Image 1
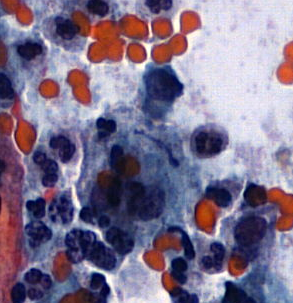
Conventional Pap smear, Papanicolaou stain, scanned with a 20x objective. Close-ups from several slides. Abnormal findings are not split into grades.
{"screening_result": "not interpretable"}
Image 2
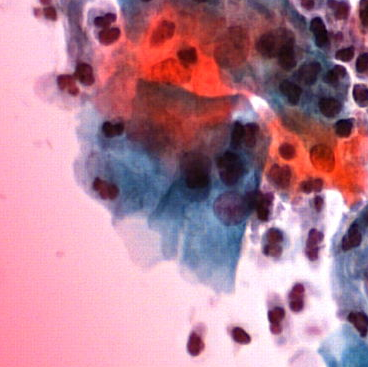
{"screening_result": "normal cells (NILM)"}
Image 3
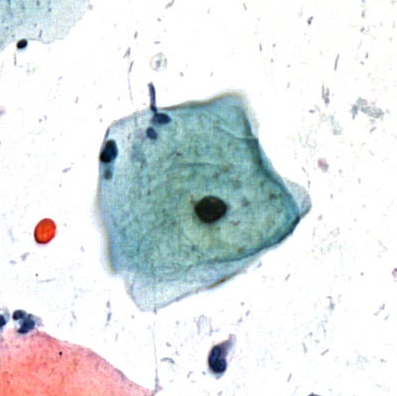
{"screening_result": "normal cells (NILM)"}
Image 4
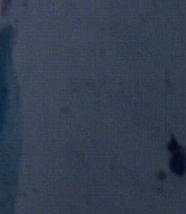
{"screening_result": "not interpretable"}
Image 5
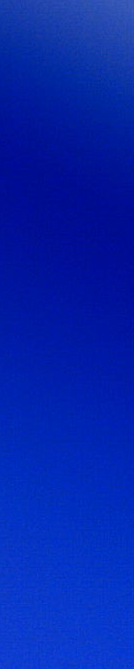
{"screening_result": "not interpretable"}
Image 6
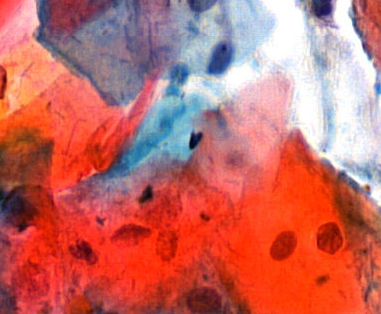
{"screening_result": "not interpretable"}